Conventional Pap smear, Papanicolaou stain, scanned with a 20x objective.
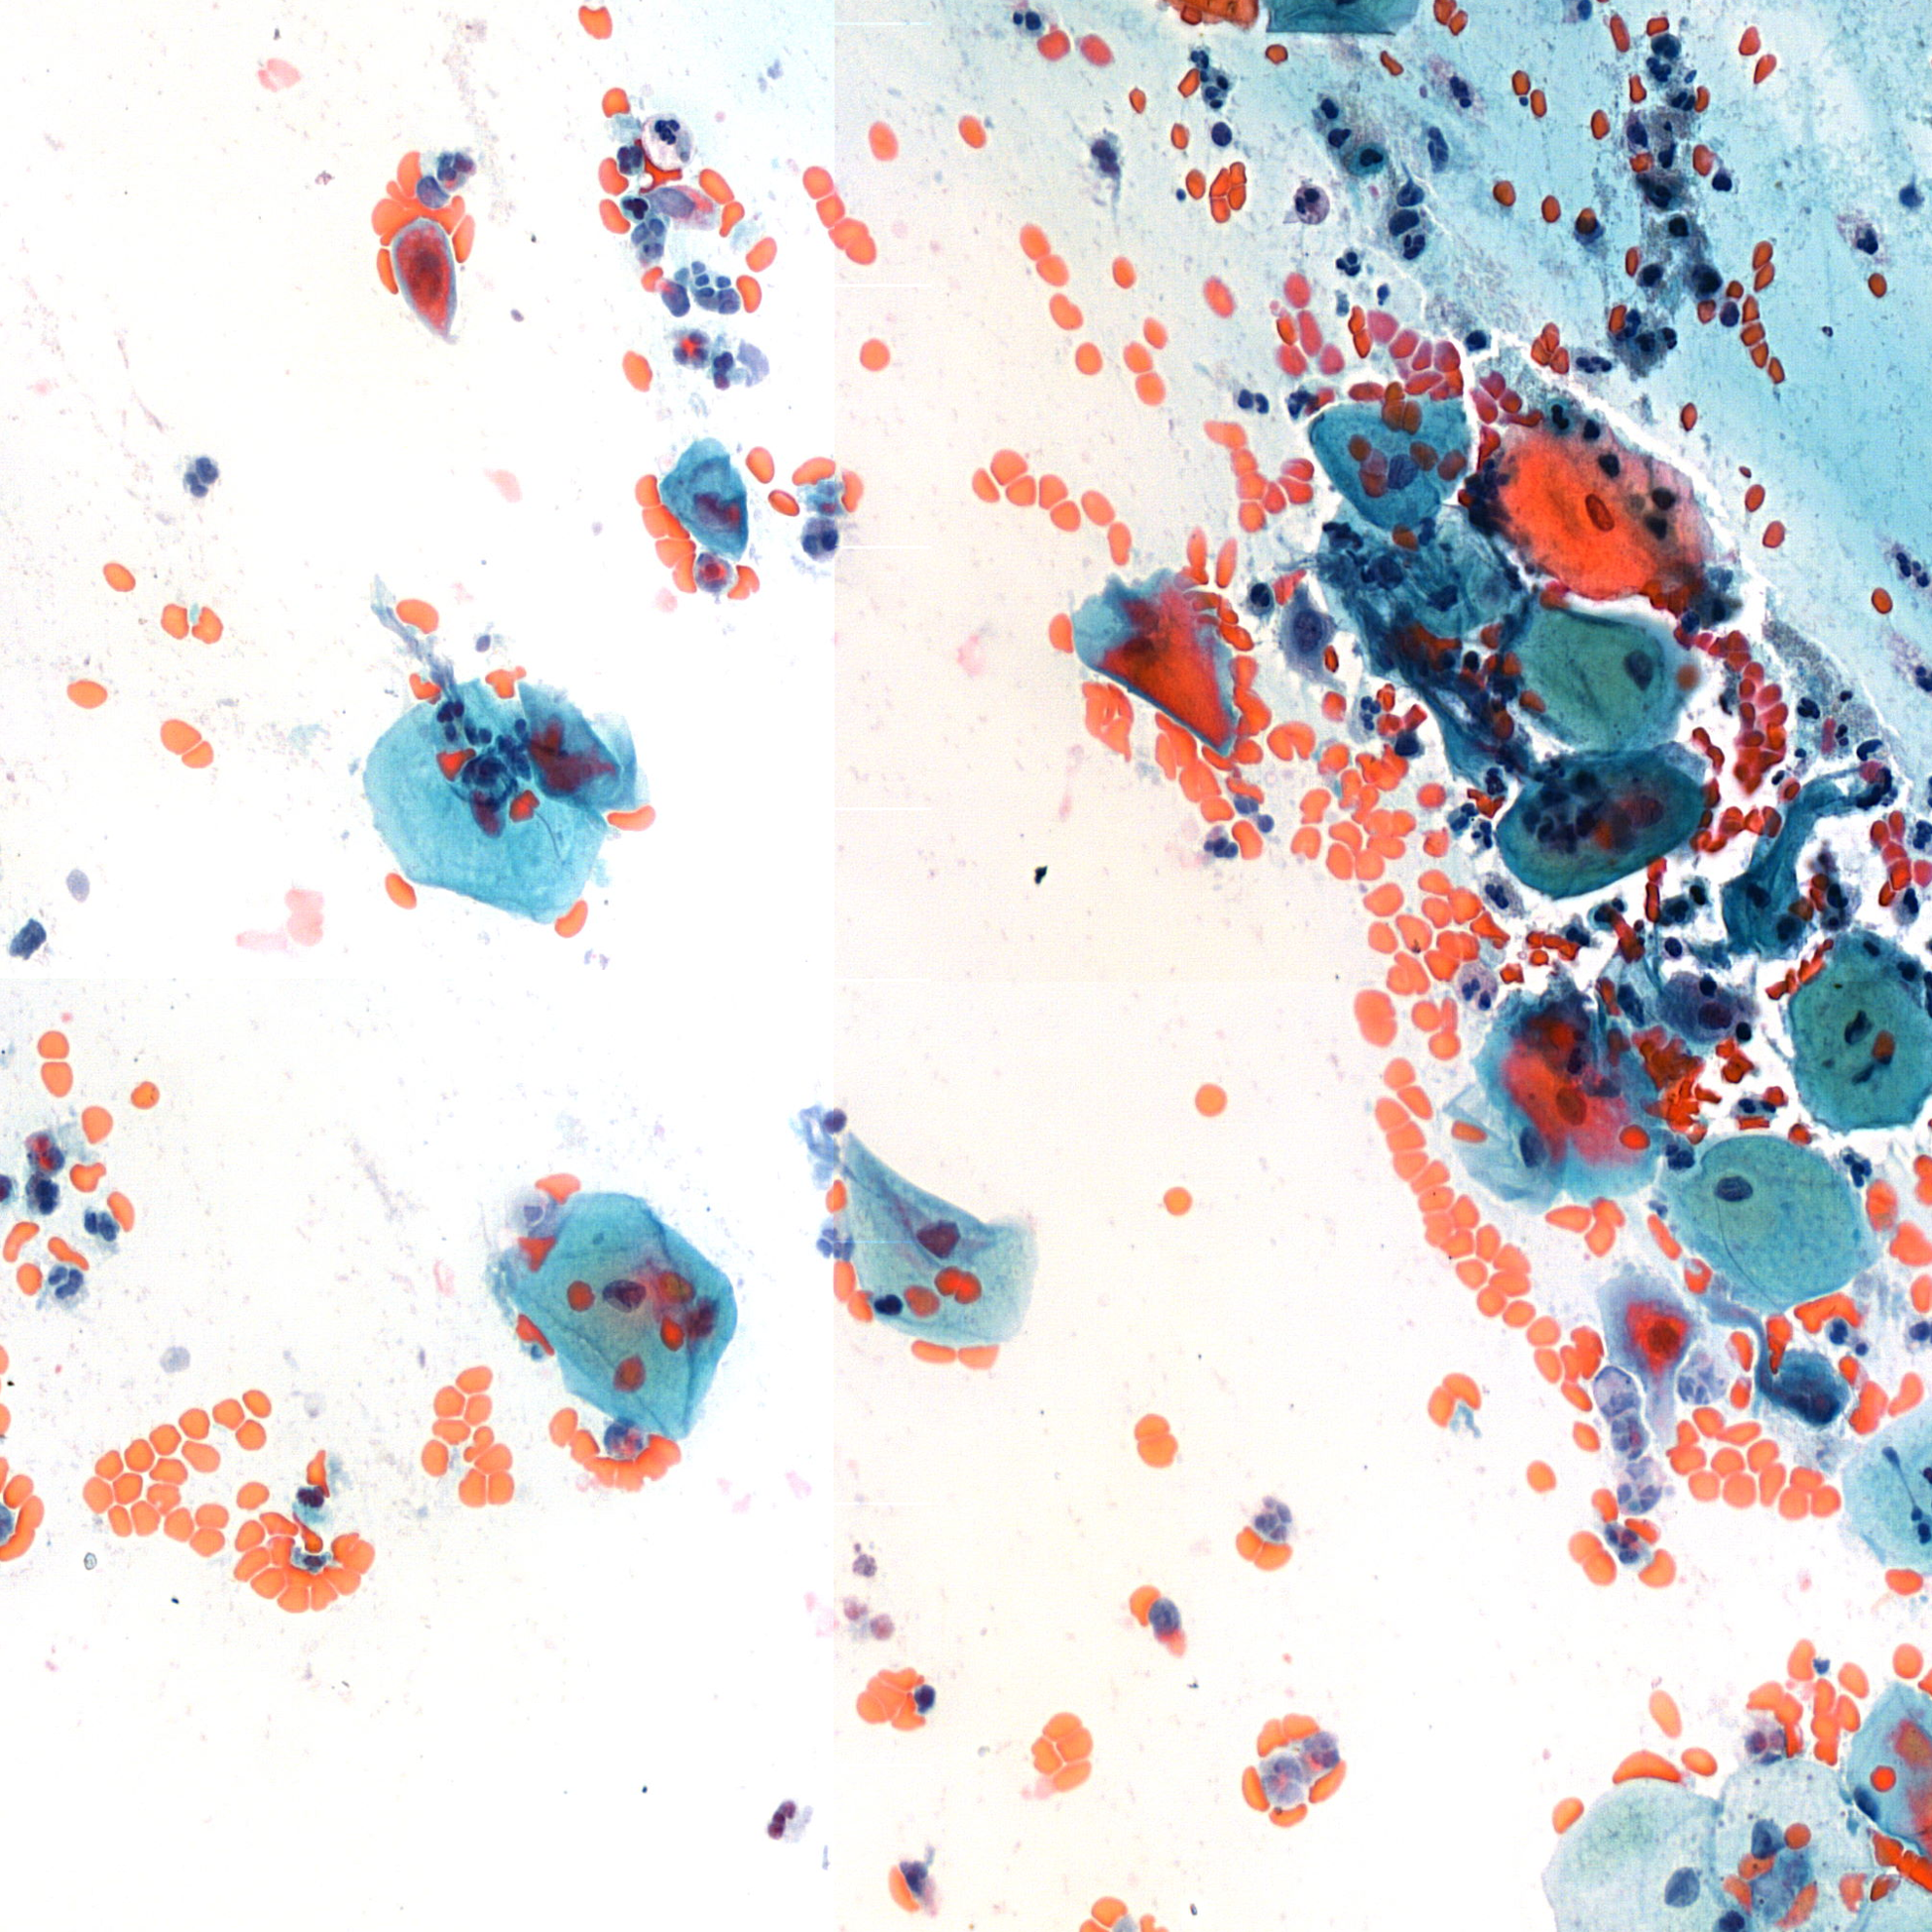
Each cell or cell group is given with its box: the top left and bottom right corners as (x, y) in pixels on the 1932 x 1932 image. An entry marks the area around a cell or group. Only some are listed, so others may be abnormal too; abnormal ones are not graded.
Epithelial cell abnormality at (1572, 890), (1817, 1120)
Negative for intraepithelial lesion or malignancy (NILM) at (732, 1079), (1112, 1441)
Negative for intraepithelial lesion or malignancy (NILM) at (392, 1094), (827, 1522)